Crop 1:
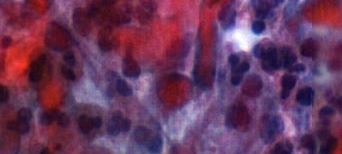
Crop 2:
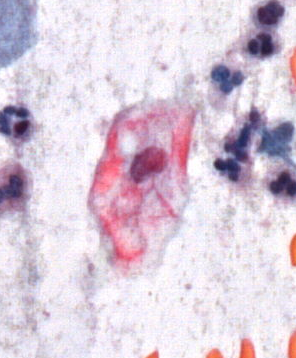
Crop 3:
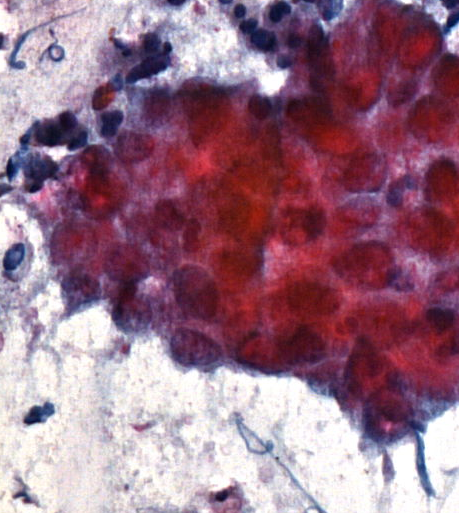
Papanicolaou-stained cervical smear.
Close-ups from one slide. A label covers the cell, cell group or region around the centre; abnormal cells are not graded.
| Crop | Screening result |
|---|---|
| 1 | unsuitable for assessment |
| 2 | abnormal epithelial cells |
| 3 | abnormal epithelial cells |